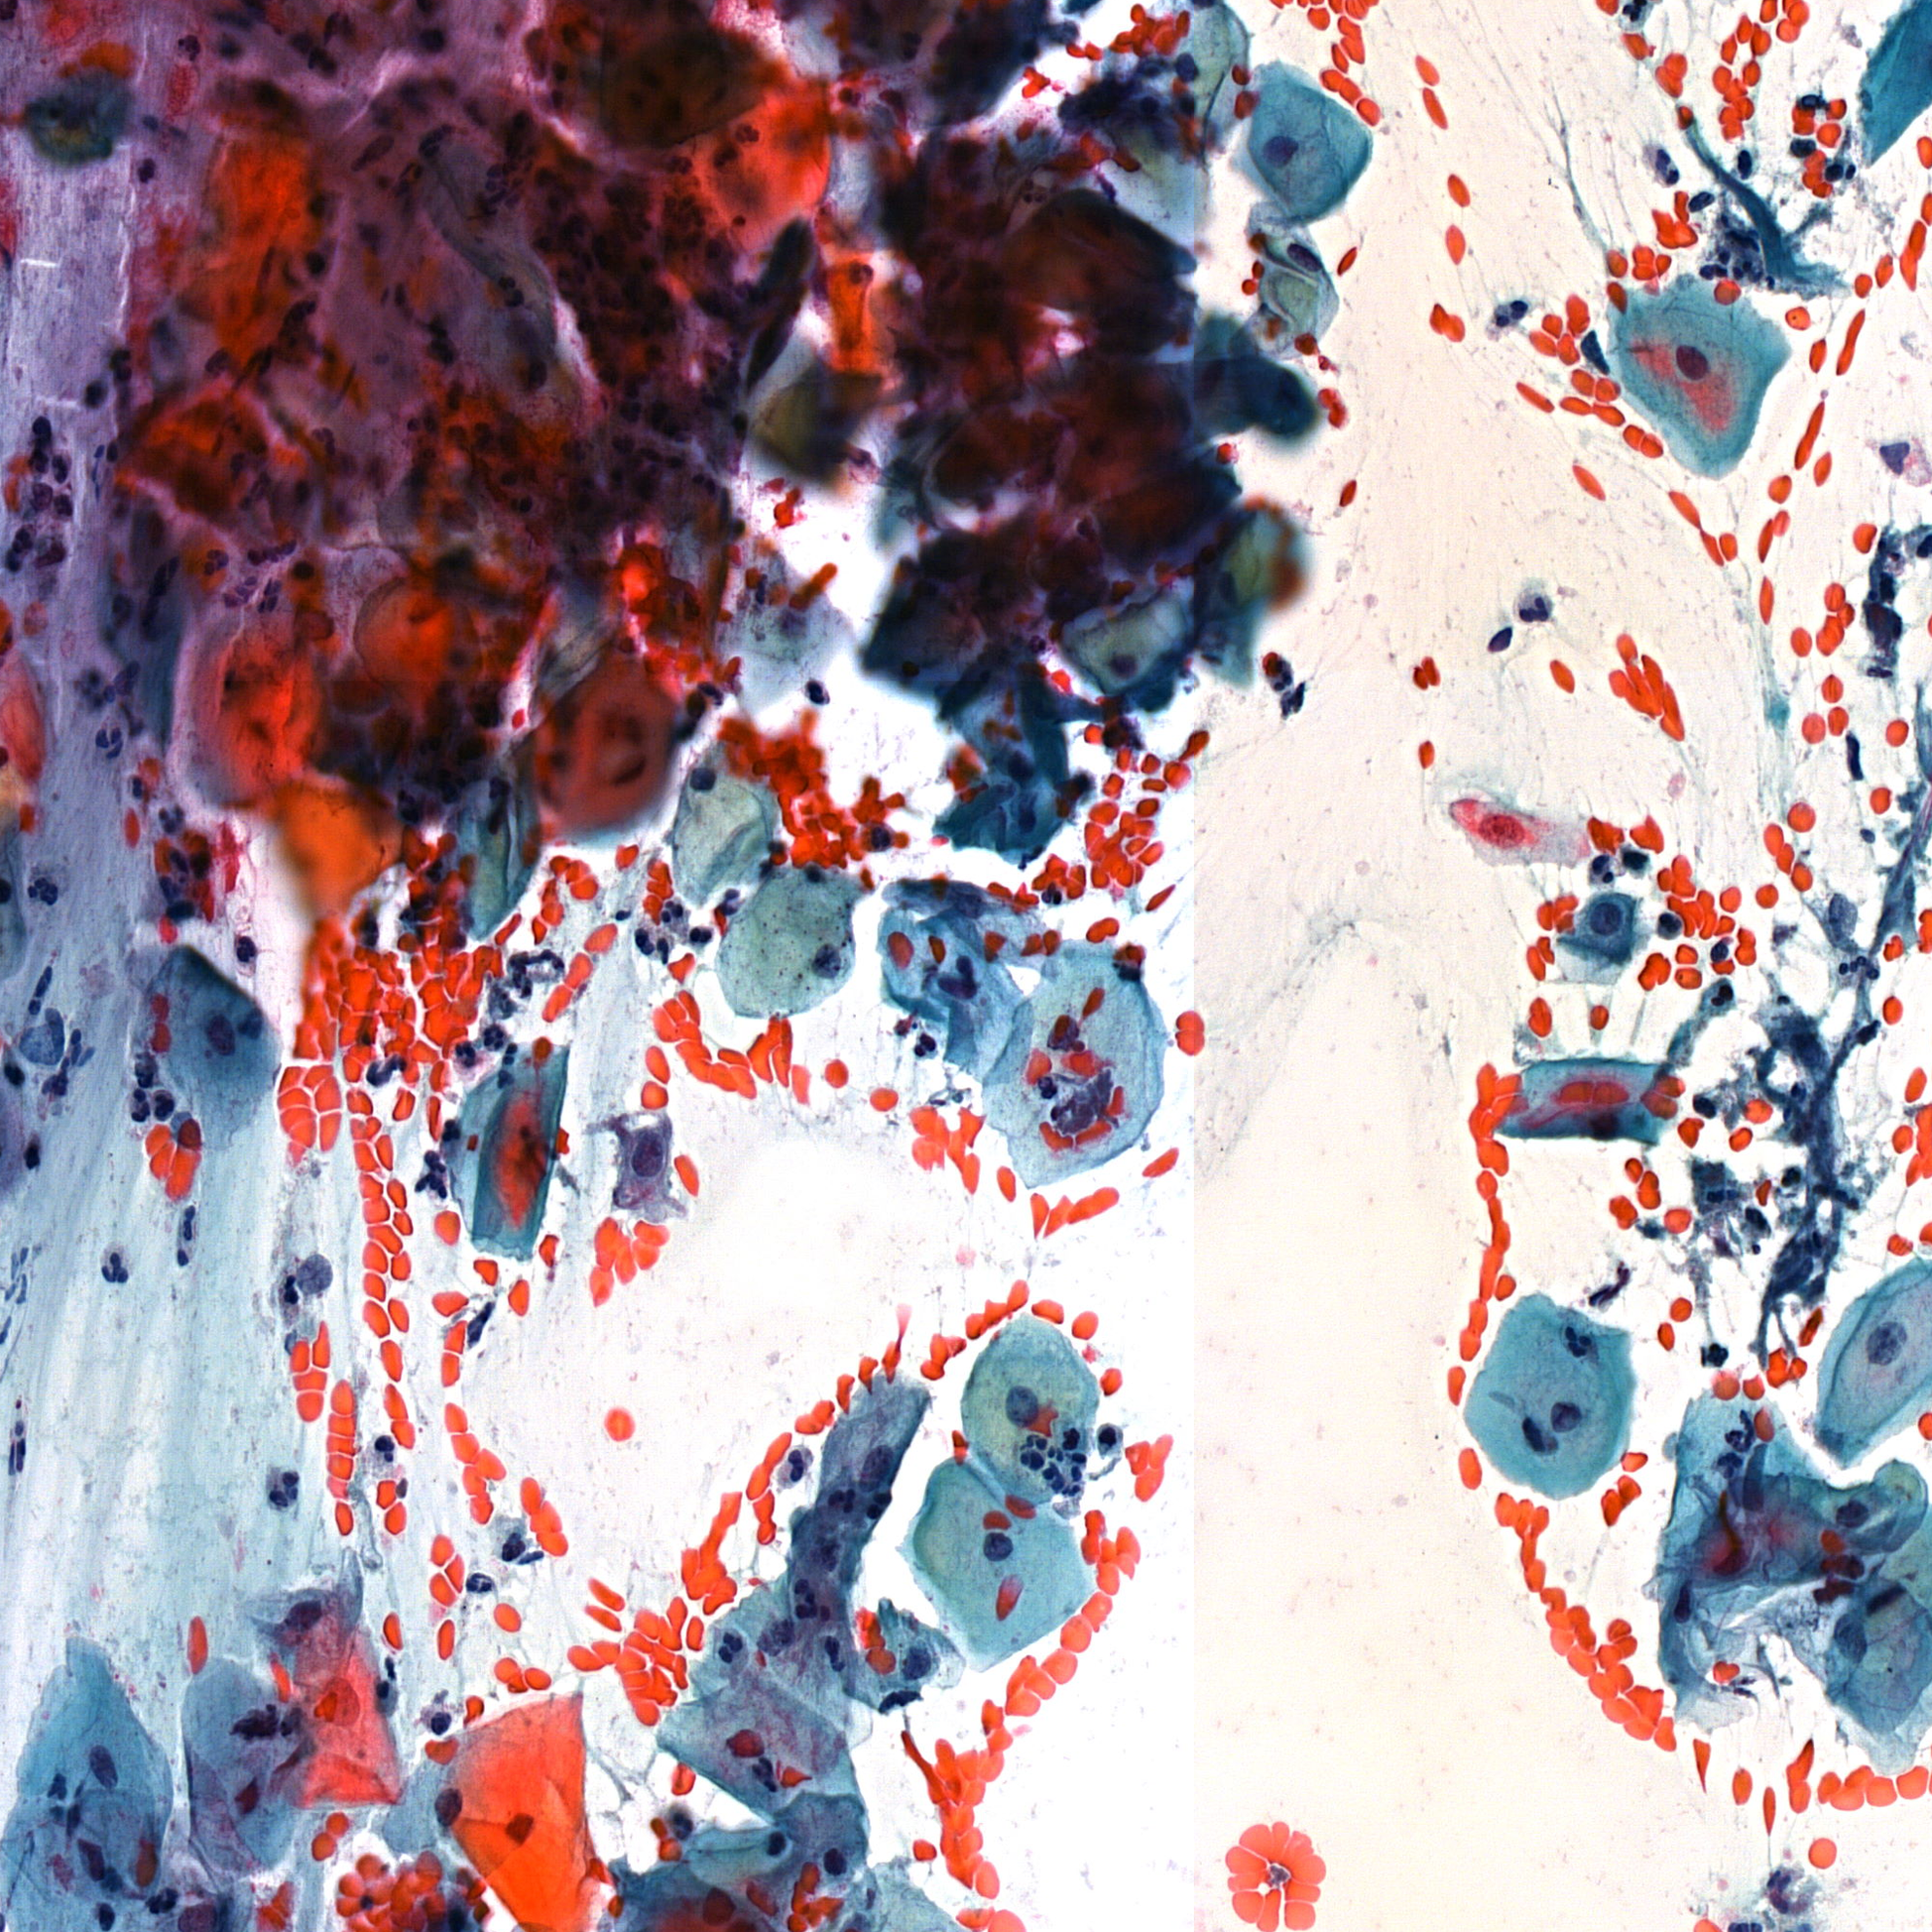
Papanicolaou-stained cervical smear.
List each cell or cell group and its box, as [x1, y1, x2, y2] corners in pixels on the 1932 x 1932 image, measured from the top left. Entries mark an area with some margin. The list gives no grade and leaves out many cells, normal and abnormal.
Abnormal epithelial cells: [1447, 969, 1770, 1232]
Negative for intraepithelial lesion or malignancy (NILM): [1725, 1171, 1932, 1544]